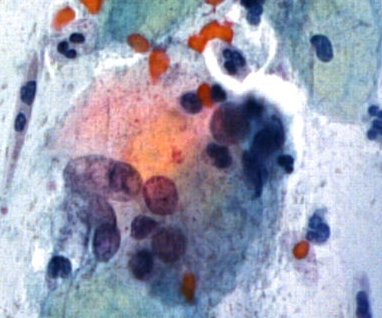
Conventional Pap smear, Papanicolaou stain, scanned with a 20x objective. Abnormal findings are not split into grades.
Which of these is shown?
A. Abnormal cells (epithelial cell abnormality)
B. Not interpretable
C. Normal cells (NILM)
C. Normal cells (NILM)